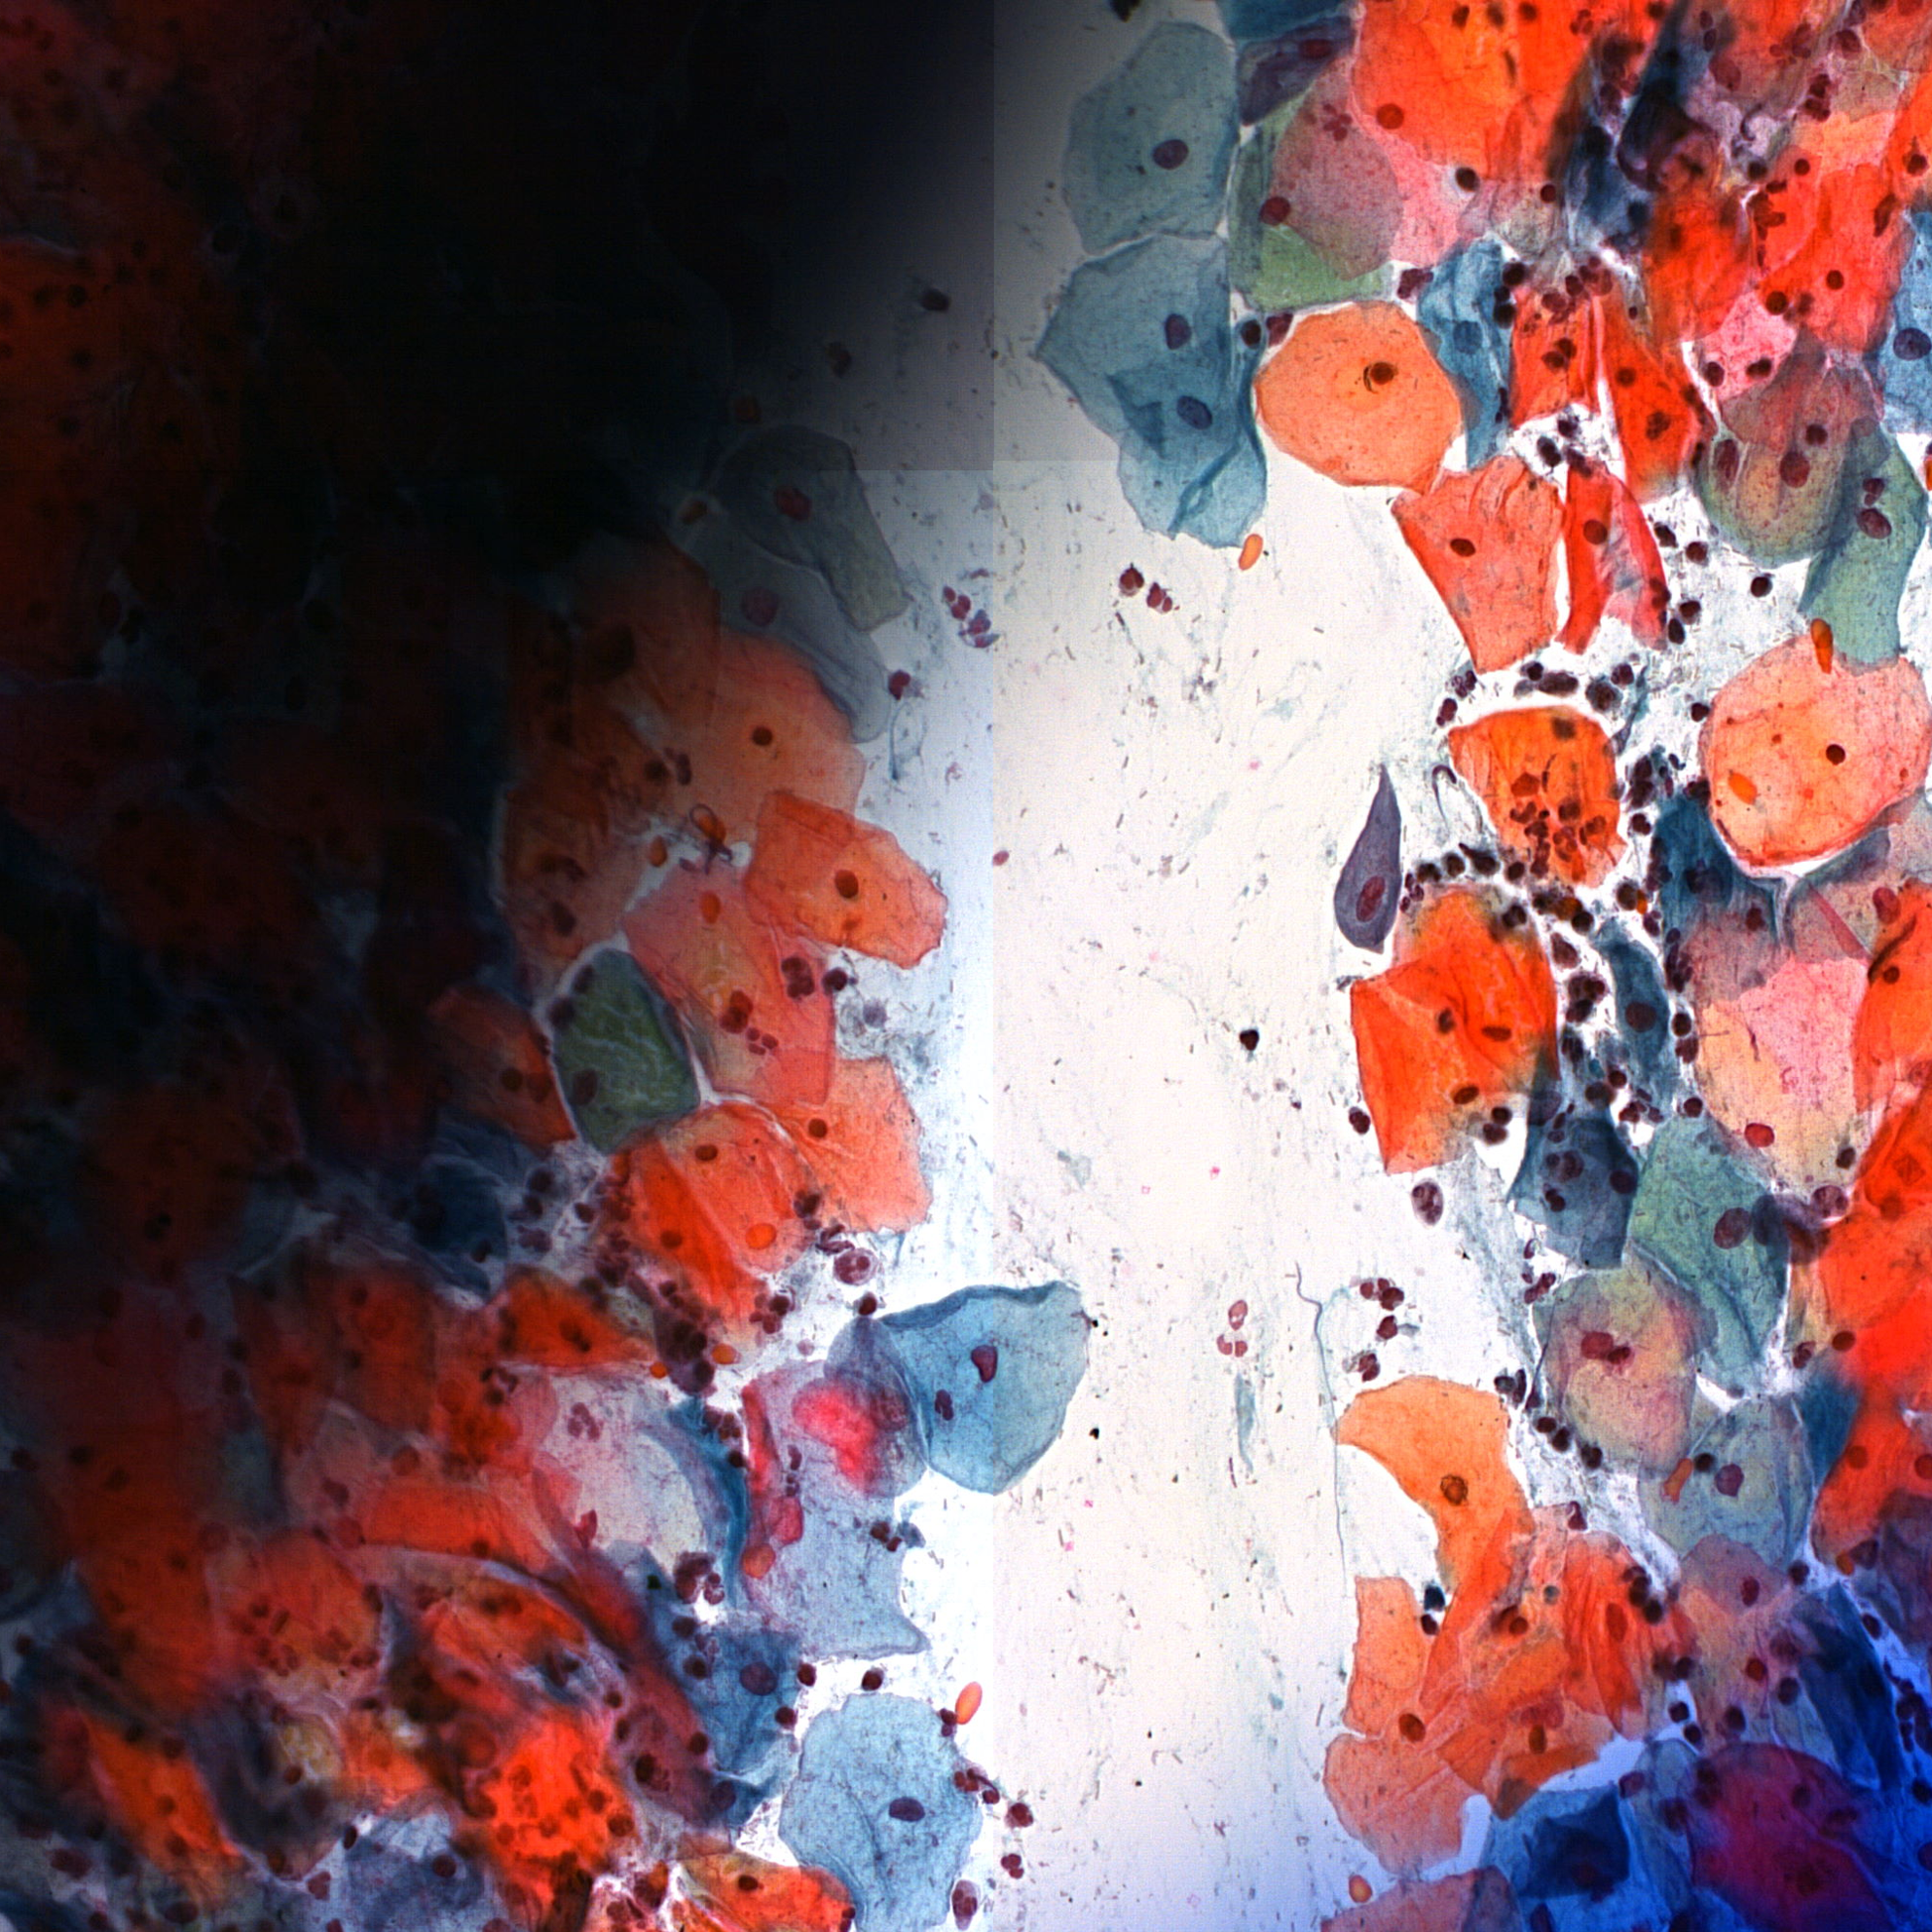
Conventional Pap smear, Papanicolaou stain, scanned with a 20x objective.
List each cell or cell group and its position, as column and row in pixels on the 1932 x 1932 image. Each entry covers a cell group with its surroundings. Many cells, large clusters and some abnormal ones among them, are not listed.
- column 1186, row 434: negative for intraepithelial lesion or malignancy (NILM)
- column 883, row 1766: negative for intraepithelial lesion or malignancy (NILM)
- column 1393, row 1828: negative for intraepithelial lesion or malignancy (NILM)